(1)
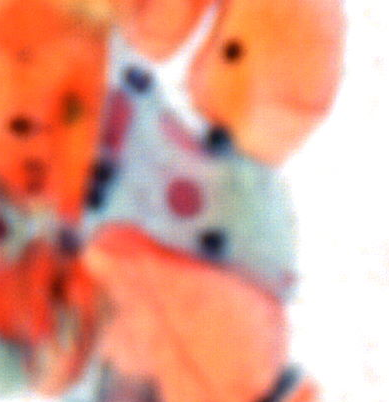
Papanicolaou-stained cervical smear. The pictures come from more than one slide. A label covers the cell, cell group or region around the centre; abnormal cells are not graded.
Screening result: not suitable for evaluation
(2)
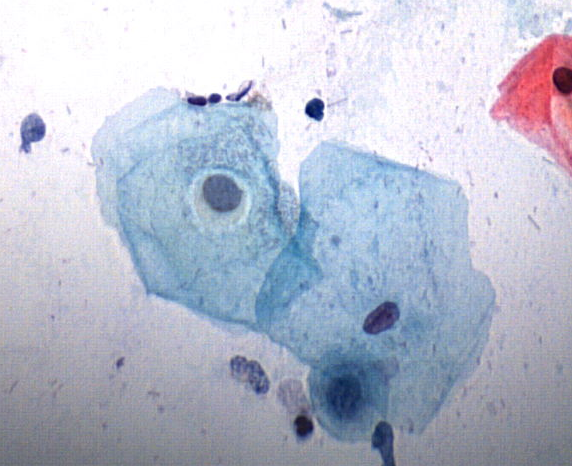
Screening result: normal cells (NILM)
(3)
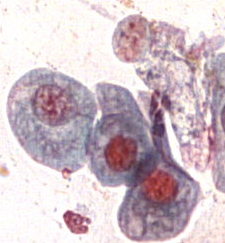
Screening result: abnormal cells (epithelial cell abnormality)
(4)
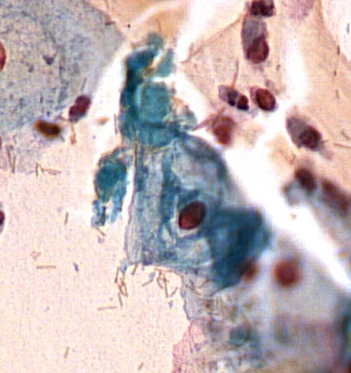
Screening result: normal cells (NILM)
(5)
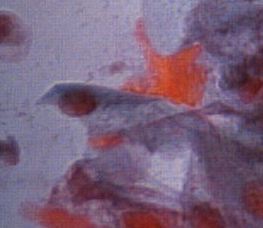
Screening result: normal cells (NILM)